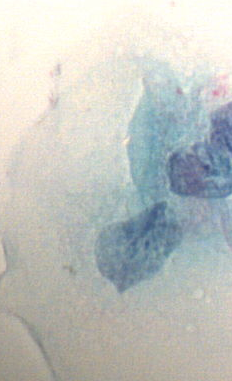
Papanicolaou-stained cervical smear.
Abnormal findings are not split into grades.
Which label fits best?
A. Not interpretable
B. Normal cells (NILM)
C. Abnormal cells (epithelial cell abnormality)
C. Abnormal cells (epithelial cell abnormality)